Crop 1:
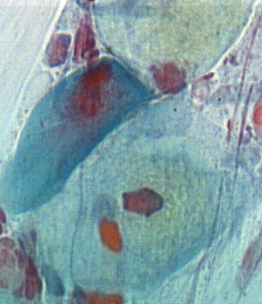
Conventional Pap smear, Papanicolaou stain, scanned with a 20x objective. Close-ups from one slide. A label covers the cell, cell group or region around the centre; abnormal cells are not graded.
{"screening_result": "normal cells (NILM)"}
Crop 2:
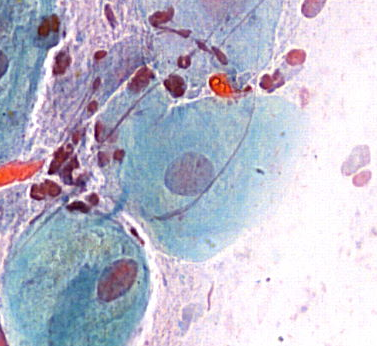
{"screening_result": "abnormal cells (epithelial cell abnormality)"}
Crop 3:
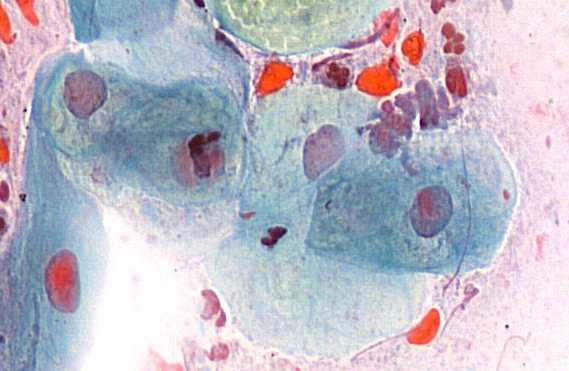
{"screening_result": "abnormal cells (epithelial cell abnormality)"}
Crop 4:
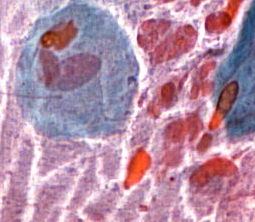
{"screening_result": "abnormal cells (epithelial cell abnormality)"}
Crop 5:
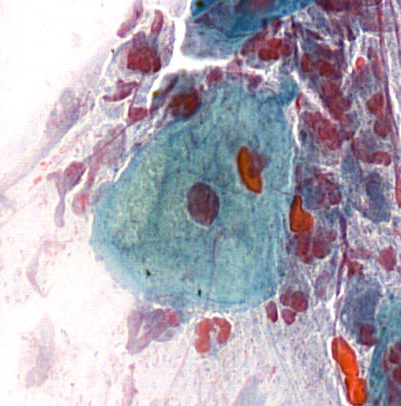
{"screening_result": "normal cells (NILM)"}